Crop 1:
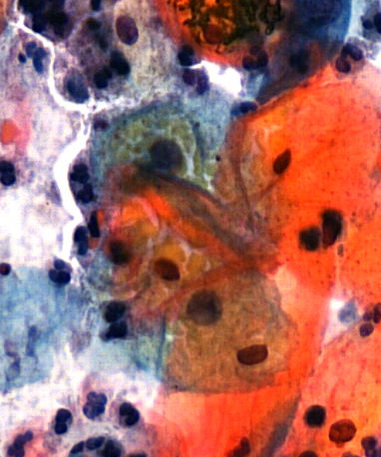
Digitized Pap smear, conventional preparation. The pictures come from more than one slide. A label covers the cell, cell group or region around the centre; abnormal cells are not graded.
Screening result: negative for intraepithelial lesion or malignancy (NILM)
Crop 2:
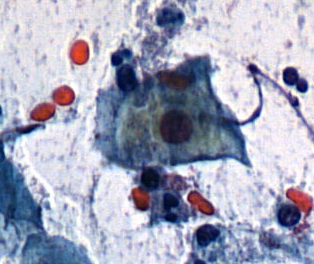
Screening result: negative for intraepithelial lesion or malignancy (NILM)